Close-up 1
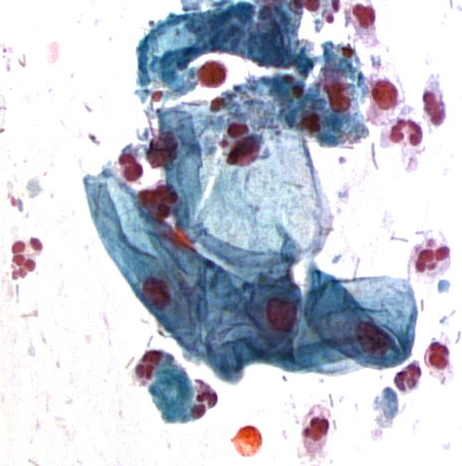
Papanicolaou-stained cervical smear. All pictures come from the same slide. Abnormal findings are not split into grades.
Read as normal cells (NILM).
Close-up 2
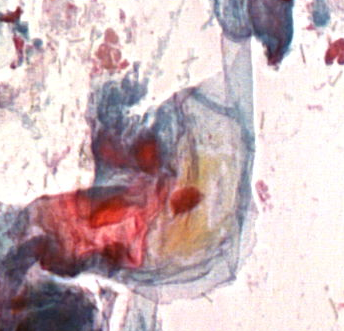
Seen here: normal cells (NILM).
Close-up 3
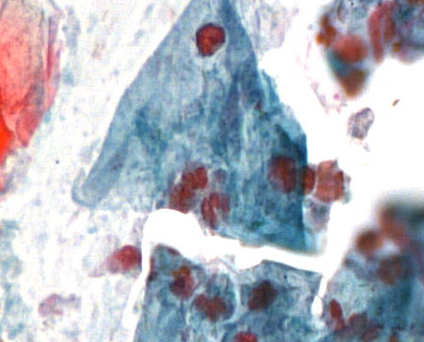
Seen here: normal cells (NILM).